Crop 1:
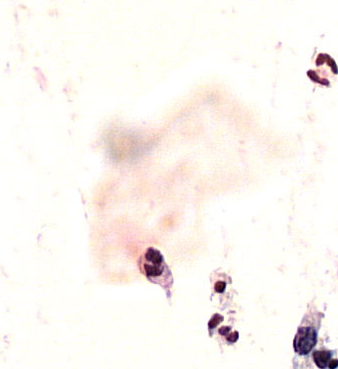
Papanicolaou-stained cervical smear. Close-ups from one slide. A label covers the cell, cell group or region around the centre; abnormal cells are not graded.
Read as unsuitable for assessment.
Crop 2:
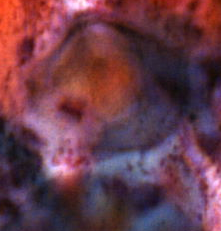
Seen here: unsuitable for assessment.
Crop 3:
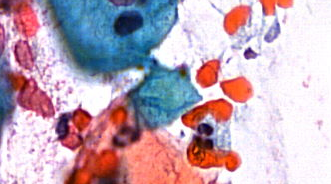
Interpretation: unsuitable for assessment.
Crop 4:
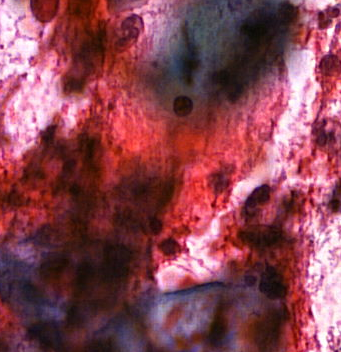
Seen here: unsuitable for assessment.
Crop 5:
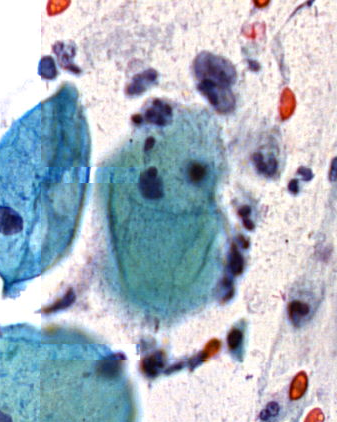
Normal, NILM.